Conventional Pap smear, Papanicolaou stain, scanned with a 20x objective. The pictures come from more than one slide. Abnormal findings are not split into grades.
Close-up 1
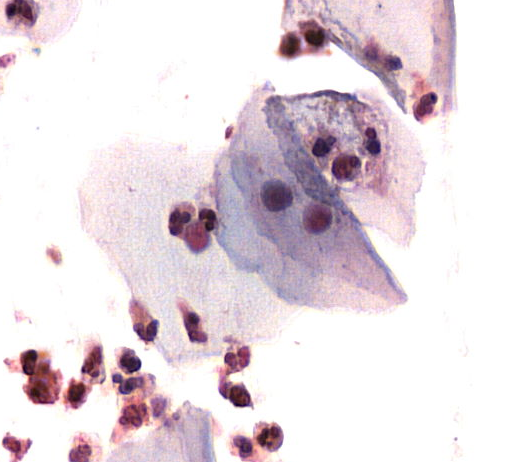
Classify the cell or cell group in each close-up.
Classified as normal, NILM.
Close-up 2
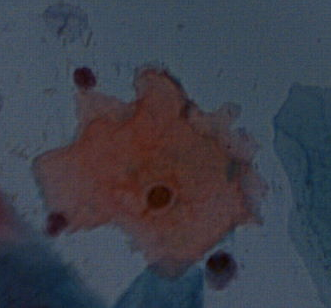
Classified as normal, NILM.
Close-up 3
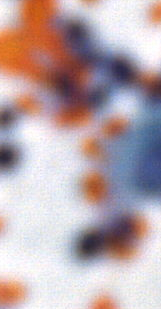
Read as not suitable for evaluation.
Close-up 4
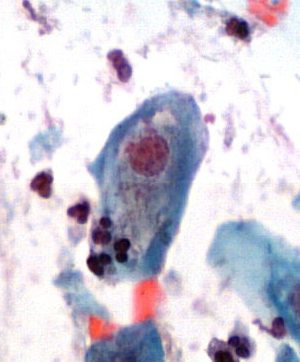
Epithelial cell abnormality.
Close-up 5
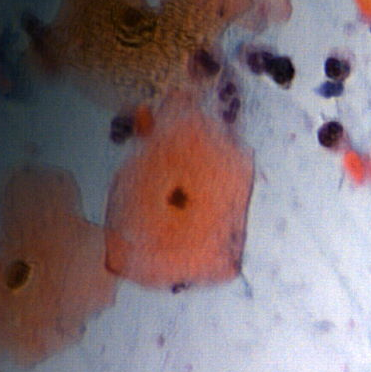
Normal, NILM.